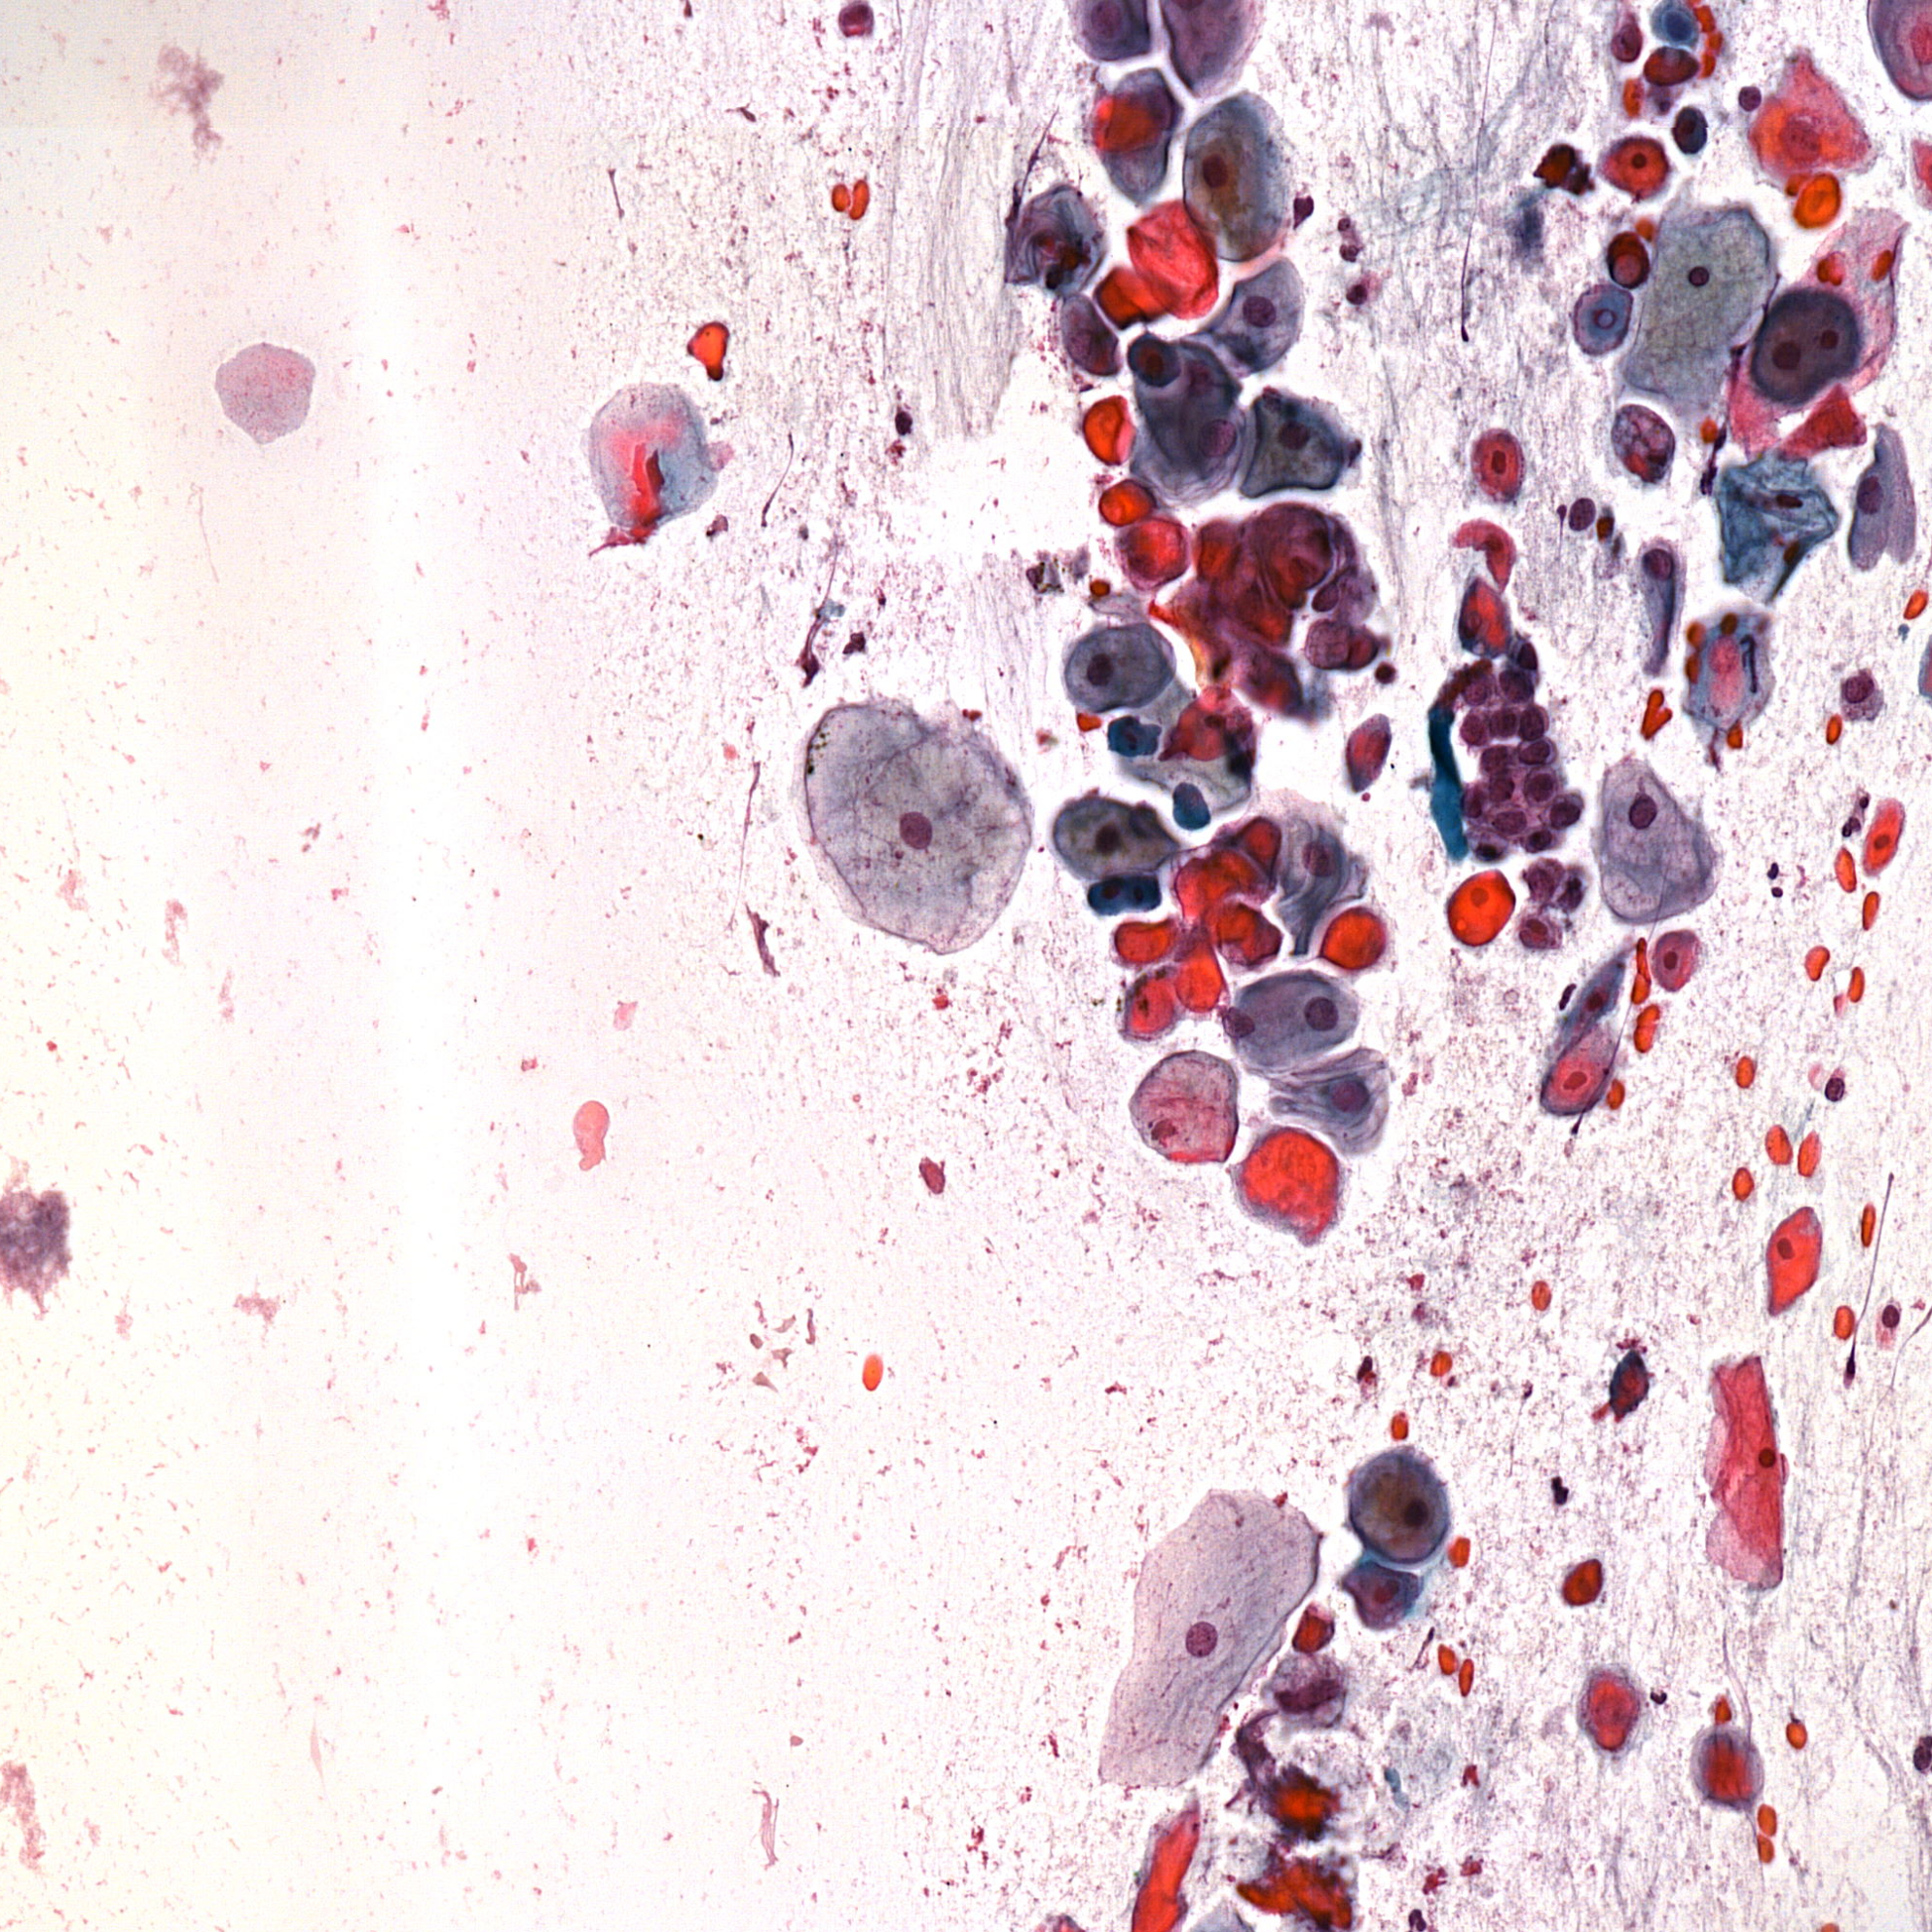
Papanicolaou-stained cervical smear.
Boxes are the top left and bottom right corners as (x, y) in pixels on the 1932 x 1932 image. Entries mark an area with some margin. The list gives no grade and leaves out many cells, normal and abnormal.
Negative for intraepithelial lesion or malignancy (NILM) at (1507, 670), (1802, 1012)